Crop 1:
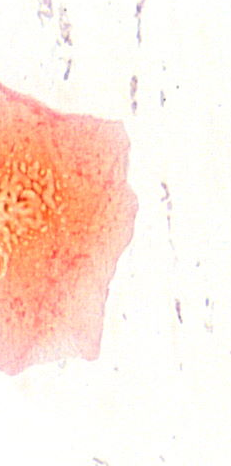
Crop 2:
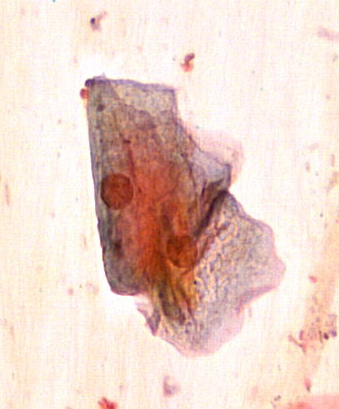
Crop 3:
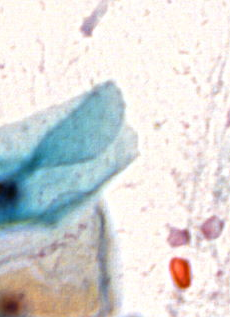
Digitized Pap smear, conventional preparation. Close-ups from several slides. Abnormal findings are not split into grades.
Crop 1: unsuitable for assessment
Crop 2: normal cells (NILM)
Crop 3: unsuitable for assessment